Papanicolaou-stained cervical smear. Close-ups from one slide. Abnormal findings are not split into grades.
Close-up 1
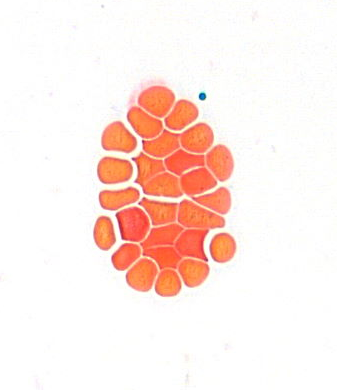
Screening result: not suitable for evaluation
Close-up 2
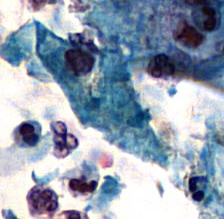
Screening result: normal cells (NILM)
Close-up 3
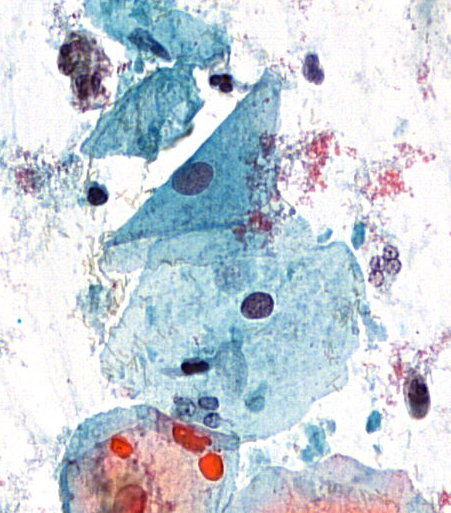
Screening result: normal cells (NILM)
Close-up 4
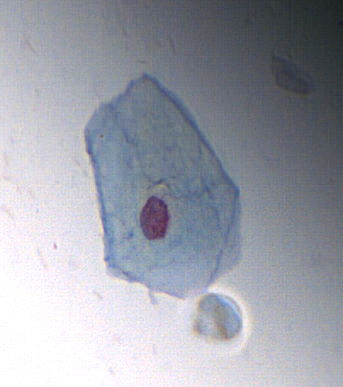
Screening result: normal cells (NILM)
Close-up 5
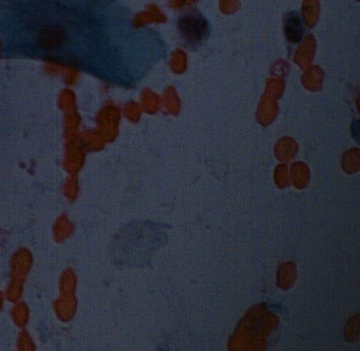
Screening result: not suitable for evaluation
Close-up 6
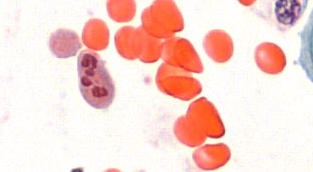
Screening result: not suitable for evaluation
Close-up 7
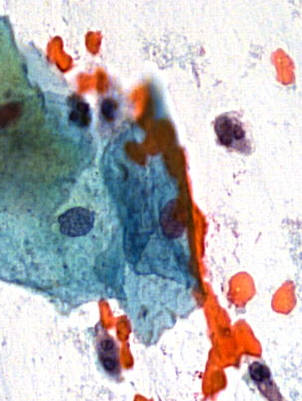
Screening result: normal cells (NILM)
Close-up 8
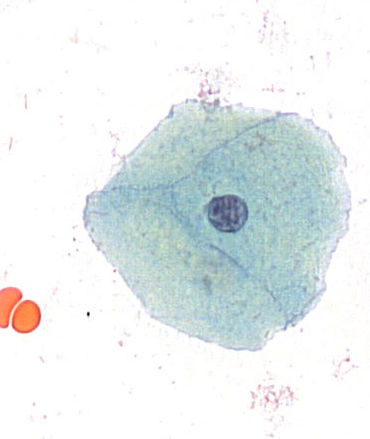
Screening result: normal cells (NILM)